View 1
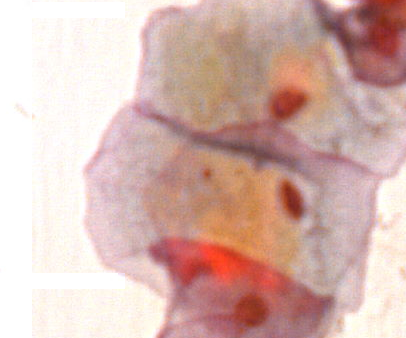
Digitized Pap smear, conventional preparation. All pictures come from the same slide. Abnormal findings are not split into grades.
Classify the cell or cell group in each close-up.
Read as normal cells (NILM).
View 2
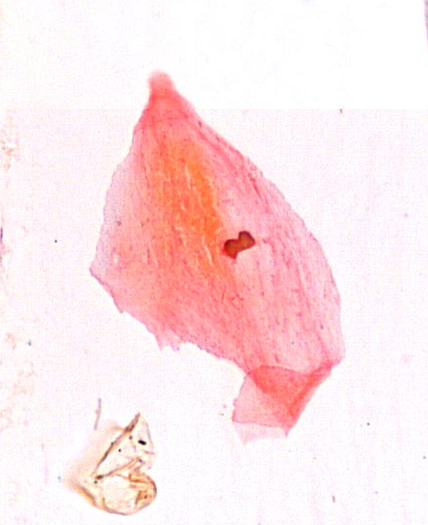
Interpretation: normal cells (NILM).
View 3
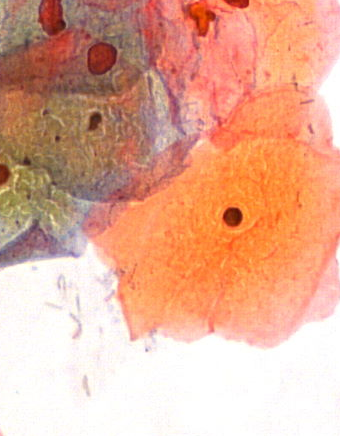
Normal cells (NILM).